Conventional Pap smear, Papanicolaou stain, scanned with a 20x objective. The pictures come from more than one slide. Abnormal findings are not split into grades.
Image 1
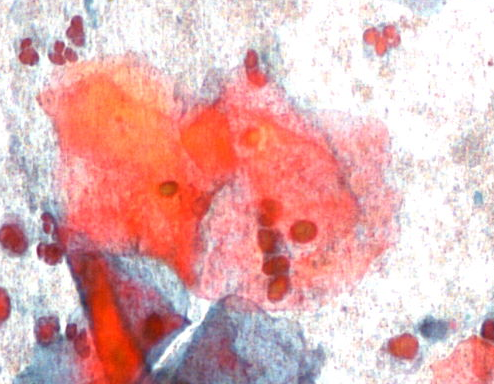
No epithelial abnormality (NILM).
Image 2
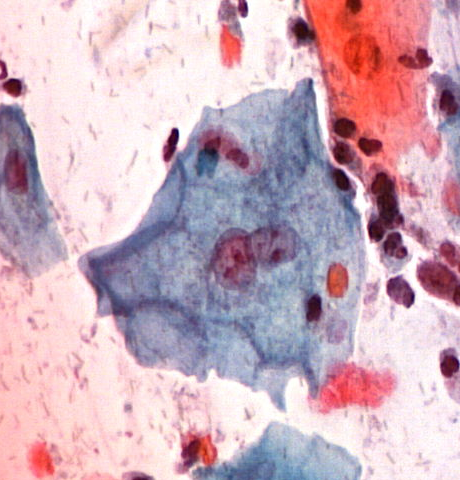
Classified as abnormal cells (epithelial cell abnormality).
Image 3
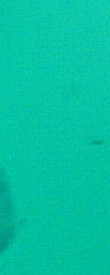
Interpretation: not interpretable.